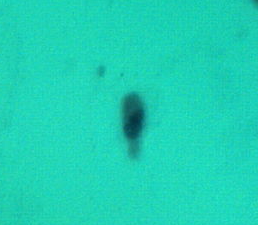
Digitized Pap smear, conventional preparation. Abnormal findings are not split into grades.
Interpretation: unsuitable for assessment.